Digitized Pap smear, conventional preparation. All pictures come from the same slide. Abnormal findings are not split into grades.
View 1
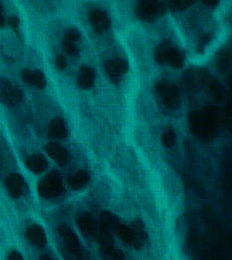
{"screening_result": "not interpretable"}
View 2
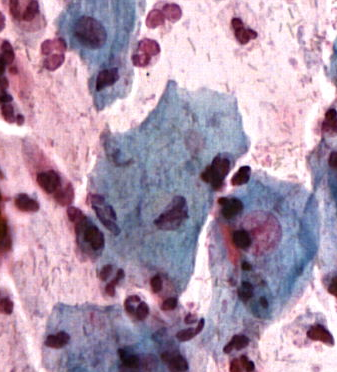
{"screening_result": "normal cells (NILM)"}
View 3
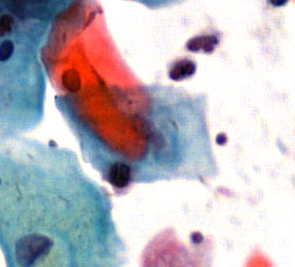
{"screening_result": "normal cells (NILM)"}
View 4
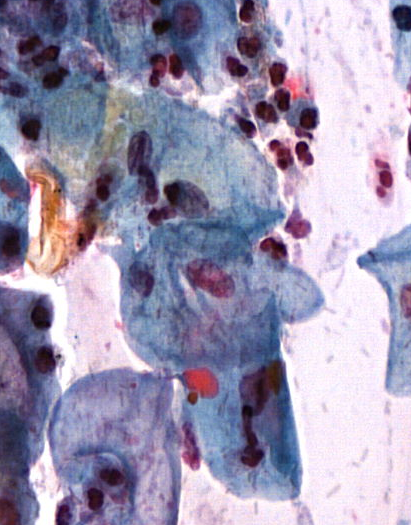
{"screening_result": "normal cells (NILM)"}